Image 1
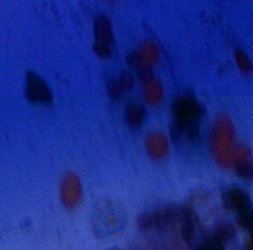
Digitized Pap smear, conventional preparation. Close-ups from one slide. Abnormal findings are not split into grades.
Classified as unsuitable for assessment.
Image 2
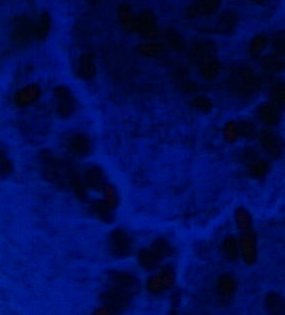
Unsuitable for assessment.
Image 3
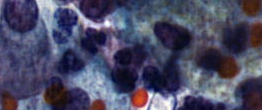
Classified as unsuitable for assessment.
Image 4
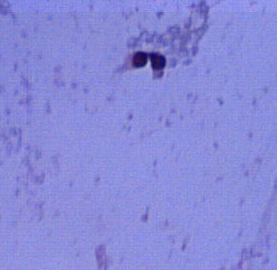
Unsuitable for assessment.
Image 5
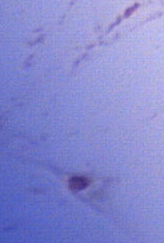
Classified as unsuitable for assessment.